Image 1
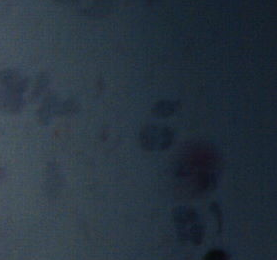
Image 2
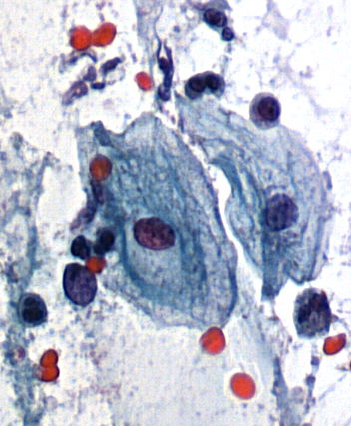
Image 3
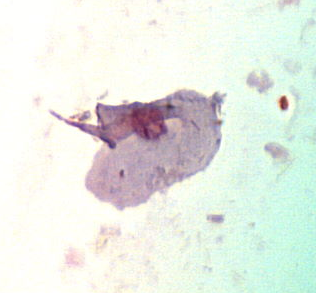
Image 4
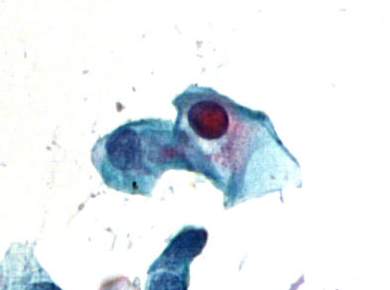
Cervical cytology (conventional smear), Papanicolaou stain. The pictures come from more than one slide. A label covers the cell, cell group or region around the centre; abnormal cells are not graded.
Image 1: unsuitable for assessment
Image 2: abnormal epithelial cells
Image 3: normal, NILM
Image 4: abnormal epithelial cells